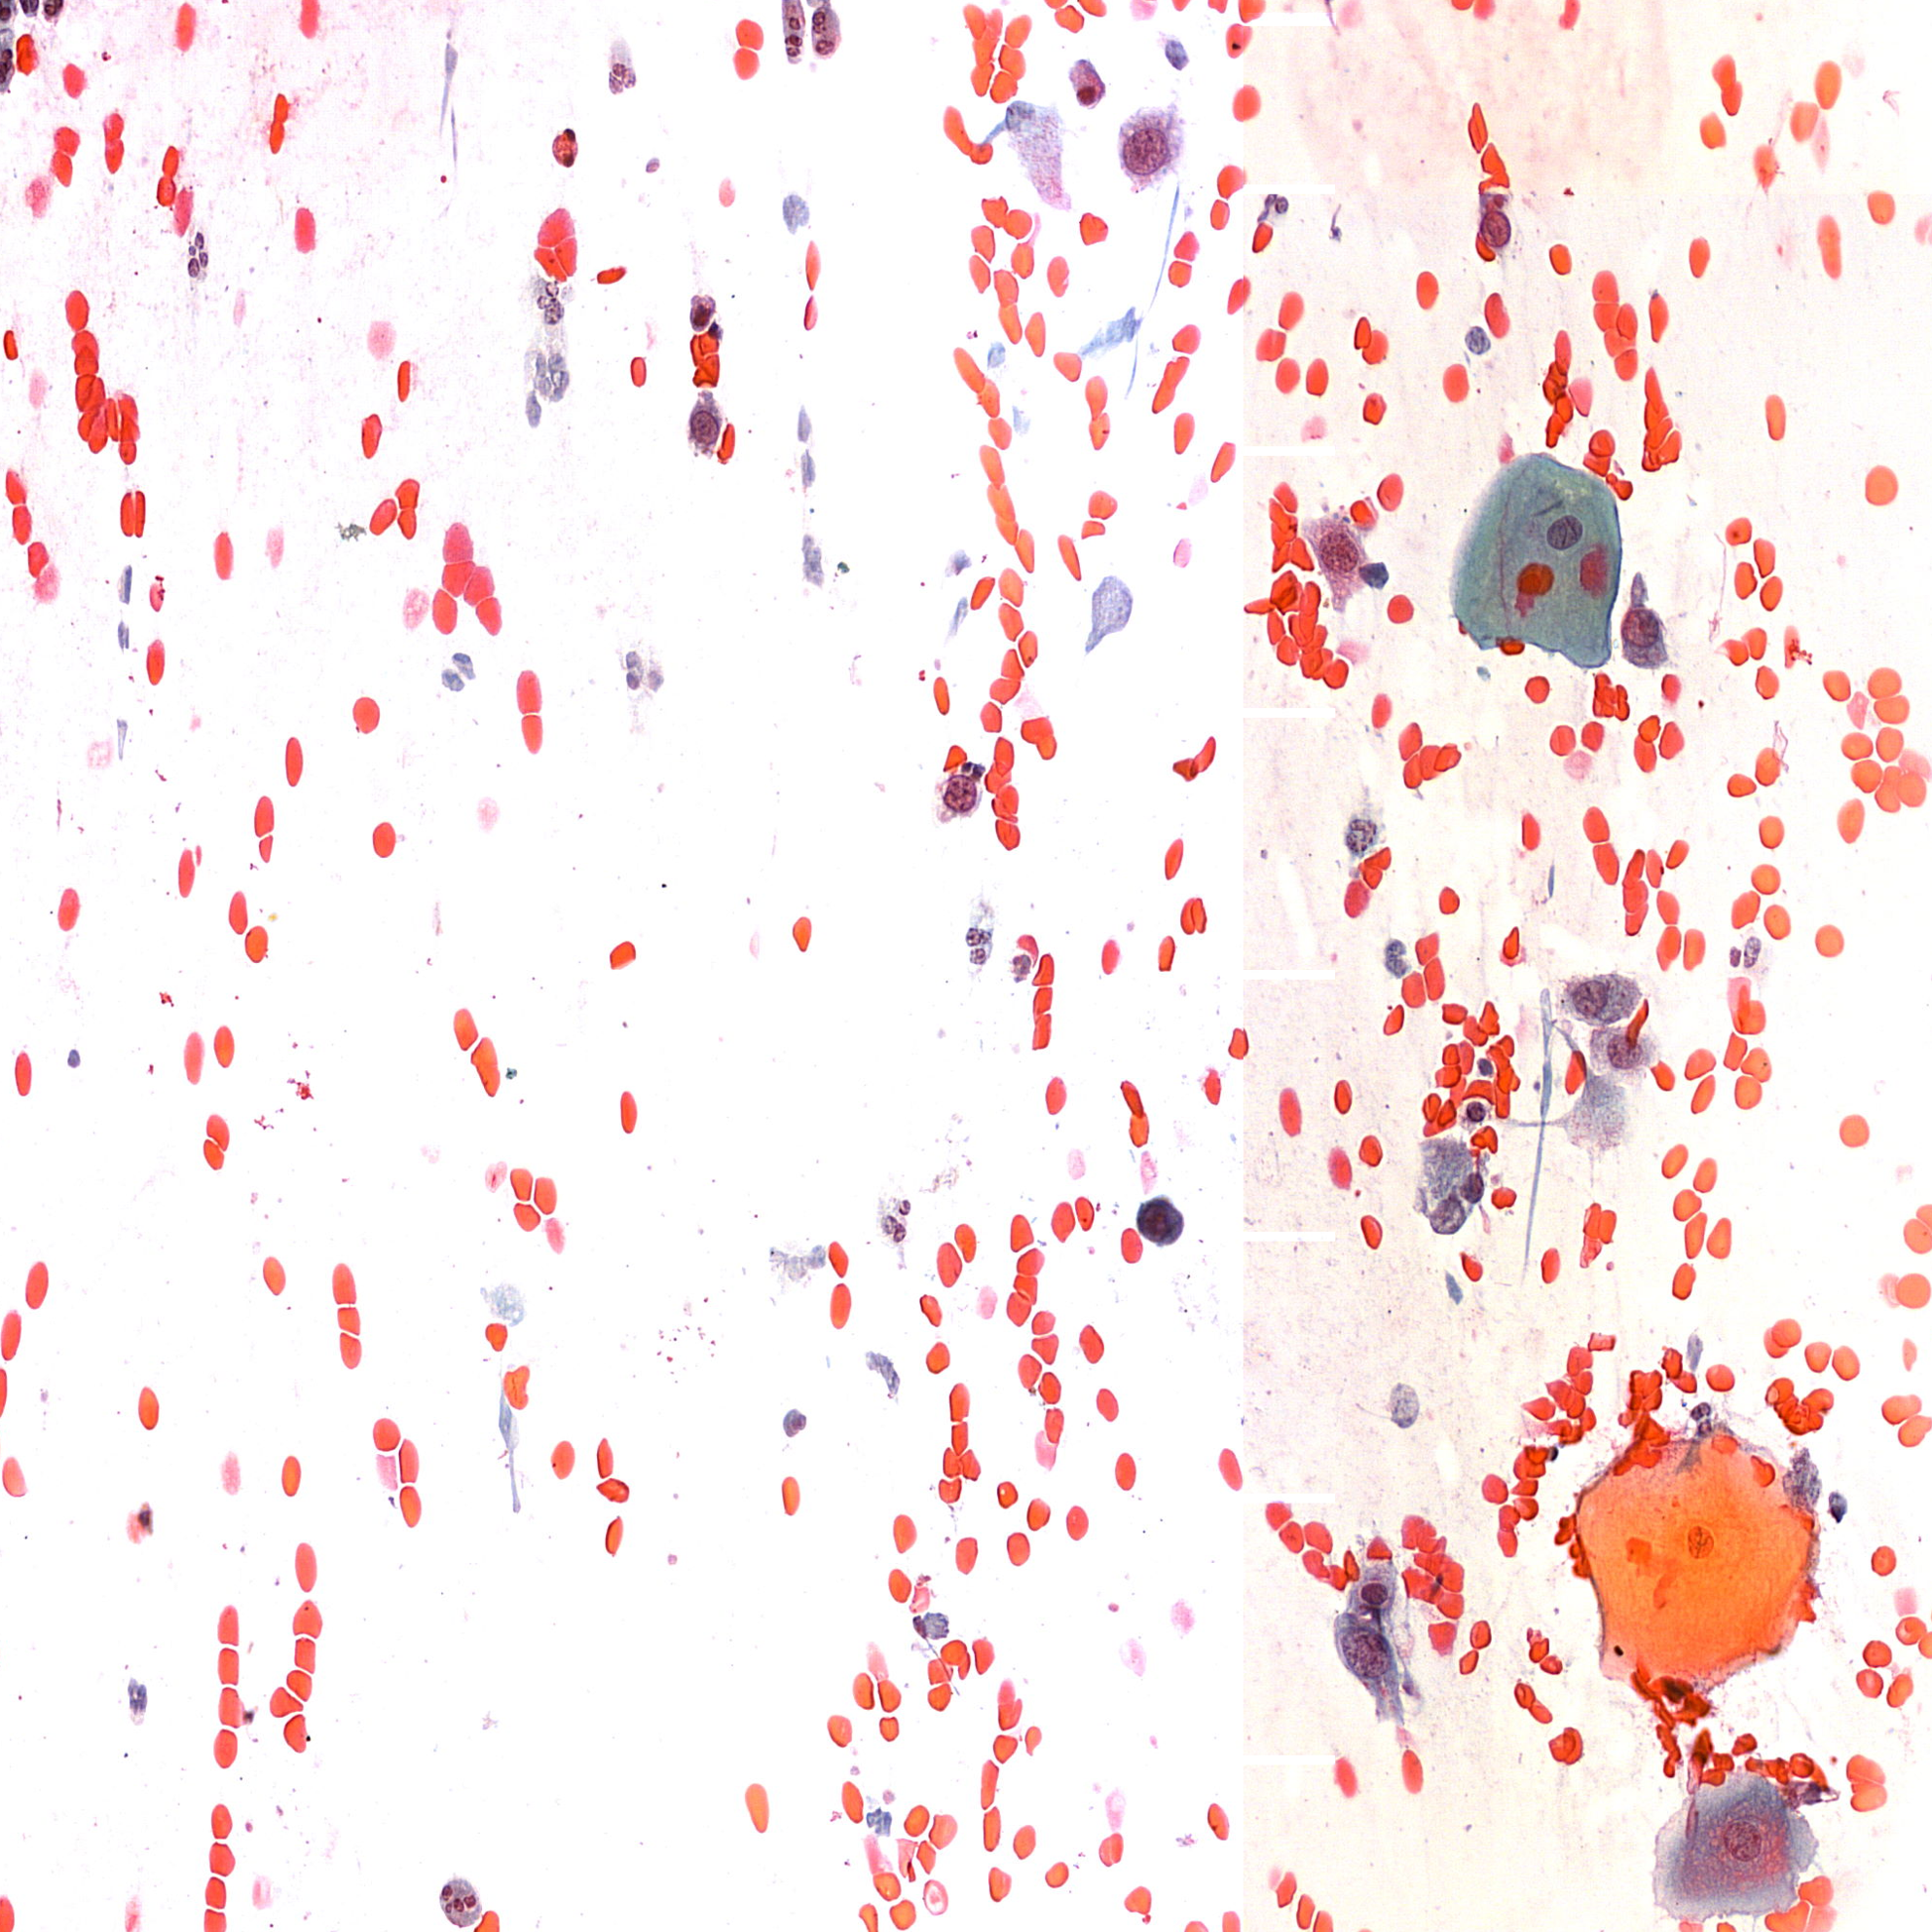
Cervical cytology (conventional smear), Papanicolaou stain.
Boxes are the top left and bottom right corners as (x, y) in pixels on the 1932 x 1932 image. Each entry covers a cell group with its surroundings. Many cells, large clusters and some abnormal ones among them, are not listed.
Abnormal epithelial cells: (1168, 443), (1453, 774); (1292, 1582), (1594, 1861); (1566, 1689), (1895, 1932)
No epithelial abnormality (NILM): (1398, 365), (1708, 656)